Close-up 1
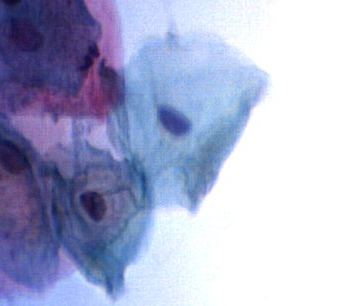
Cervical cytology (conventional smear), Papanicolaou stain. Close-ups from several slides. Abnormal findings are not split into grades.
Screening result: negative for intraepithelial lesion or malignancy (NILM)
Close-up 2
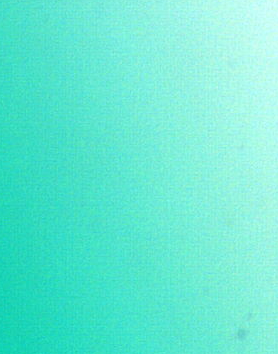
Screening result: unsuitable for assessment
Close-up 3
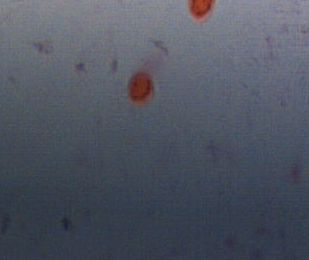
Screening result: unsuitable for assessment
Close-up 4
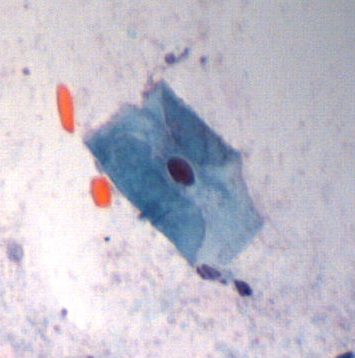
Screening result: negative for intraepithelial lesion or malignancy (NILM)
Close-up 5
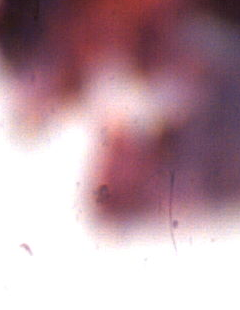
Screening result: unsuitable for assessment
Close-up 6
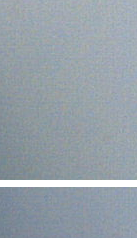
Screening result: unsuitable for assessment